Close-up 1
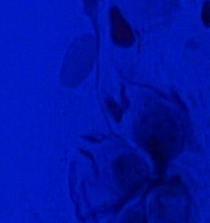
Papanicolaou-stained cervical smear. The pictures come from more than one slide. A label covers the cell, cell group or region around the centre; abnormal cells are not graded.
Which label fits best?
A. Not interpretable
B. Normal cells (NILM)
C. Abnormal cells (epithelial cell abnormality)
A. Not interpretable
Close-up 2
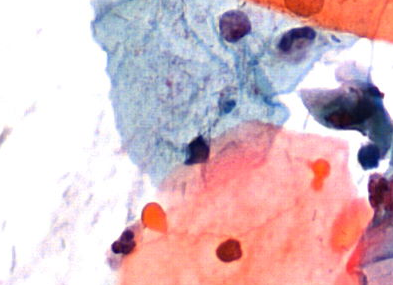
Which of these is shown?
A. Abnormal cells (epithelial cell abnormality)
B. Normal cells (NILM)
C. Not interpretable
B. Normal cells (NILM)
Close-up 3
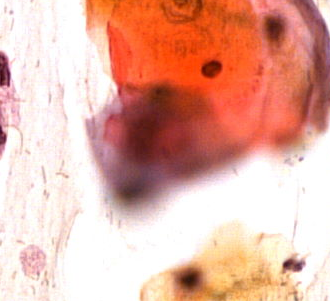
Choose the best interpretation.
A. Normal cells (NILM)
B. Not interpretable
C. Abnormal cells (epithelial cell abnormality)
A. Normal cells (NILM)